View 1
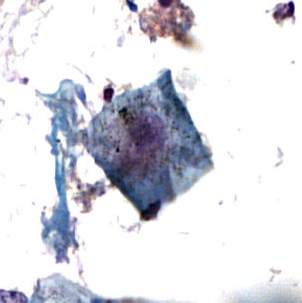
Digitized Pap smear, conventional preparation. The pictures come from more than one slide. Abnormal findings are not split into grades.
Read as not suitable for evaluation.
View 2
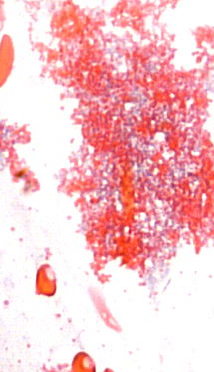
Interpretation: not suitable for evaluation.
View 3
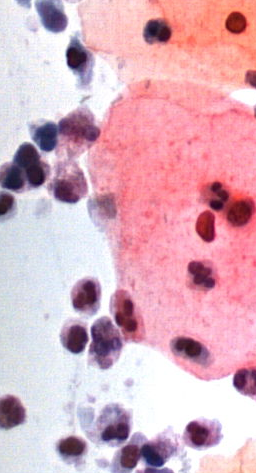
Normal, NILM.
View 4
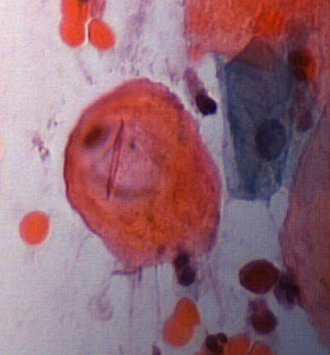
Seen here: normal, NILM.
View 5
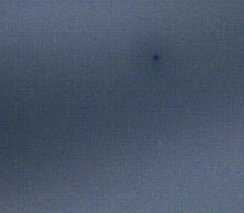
Classified as not suitable for evaluation.
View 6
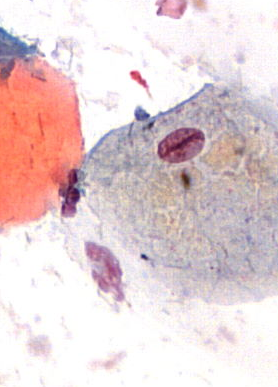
Classified as normal, NILM.